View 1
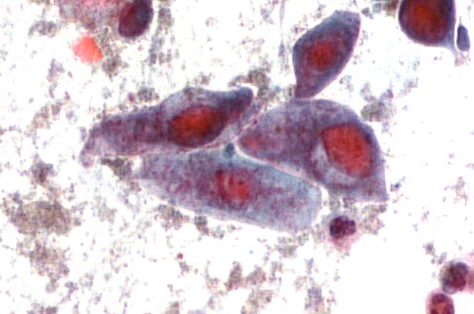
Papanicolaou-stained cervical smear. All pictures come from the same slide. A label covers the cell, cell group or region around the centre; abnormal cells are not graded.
Abnormal cells (epithelial cell abnormality).
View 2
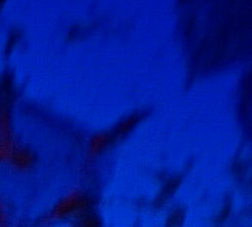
Classified as unsuitable for assessment.
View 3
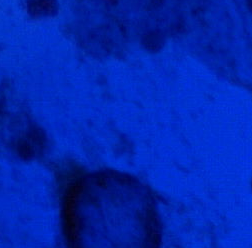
Classified as unsuitable for assessment.
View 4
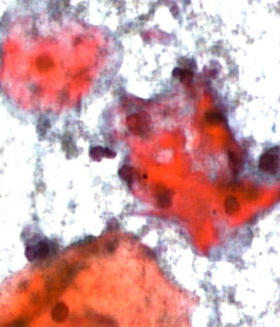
Classified as unsuitable for assessment.
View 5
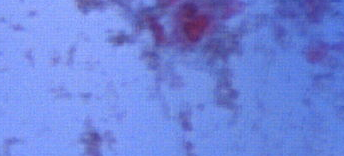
Read as unsuitable for assessment.